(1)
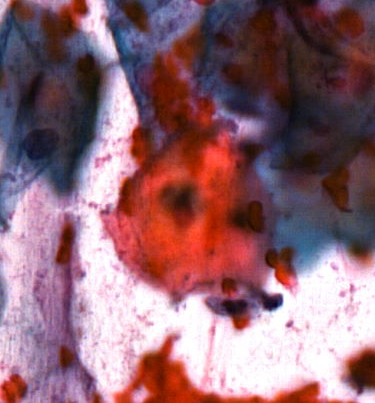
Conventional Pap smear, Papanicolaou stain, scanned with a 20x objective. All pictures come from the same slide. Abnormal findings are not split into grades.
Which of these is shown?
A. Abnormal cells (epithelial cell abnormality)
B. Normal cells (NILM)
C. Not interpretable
B. Normal cells (NILM)
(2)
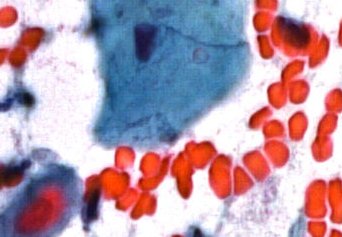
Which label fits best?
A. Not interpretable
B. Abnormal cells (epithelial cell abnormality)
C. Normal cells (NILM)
C. Normal cells (NILM)